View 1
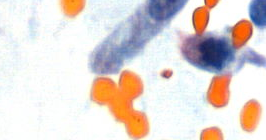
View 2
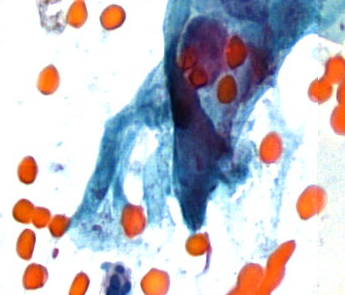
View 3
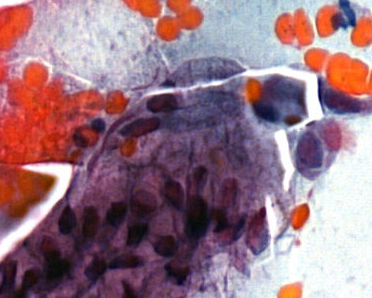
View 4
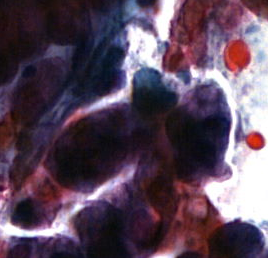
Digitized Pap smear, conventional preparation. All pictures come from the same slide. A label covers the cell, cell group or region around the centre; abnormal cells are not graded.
View 1: not suitable for evaluation
View 2: abnormal epithelial cells
View 3: normal cells (NILM)
View 4: abnormal epithelial cells